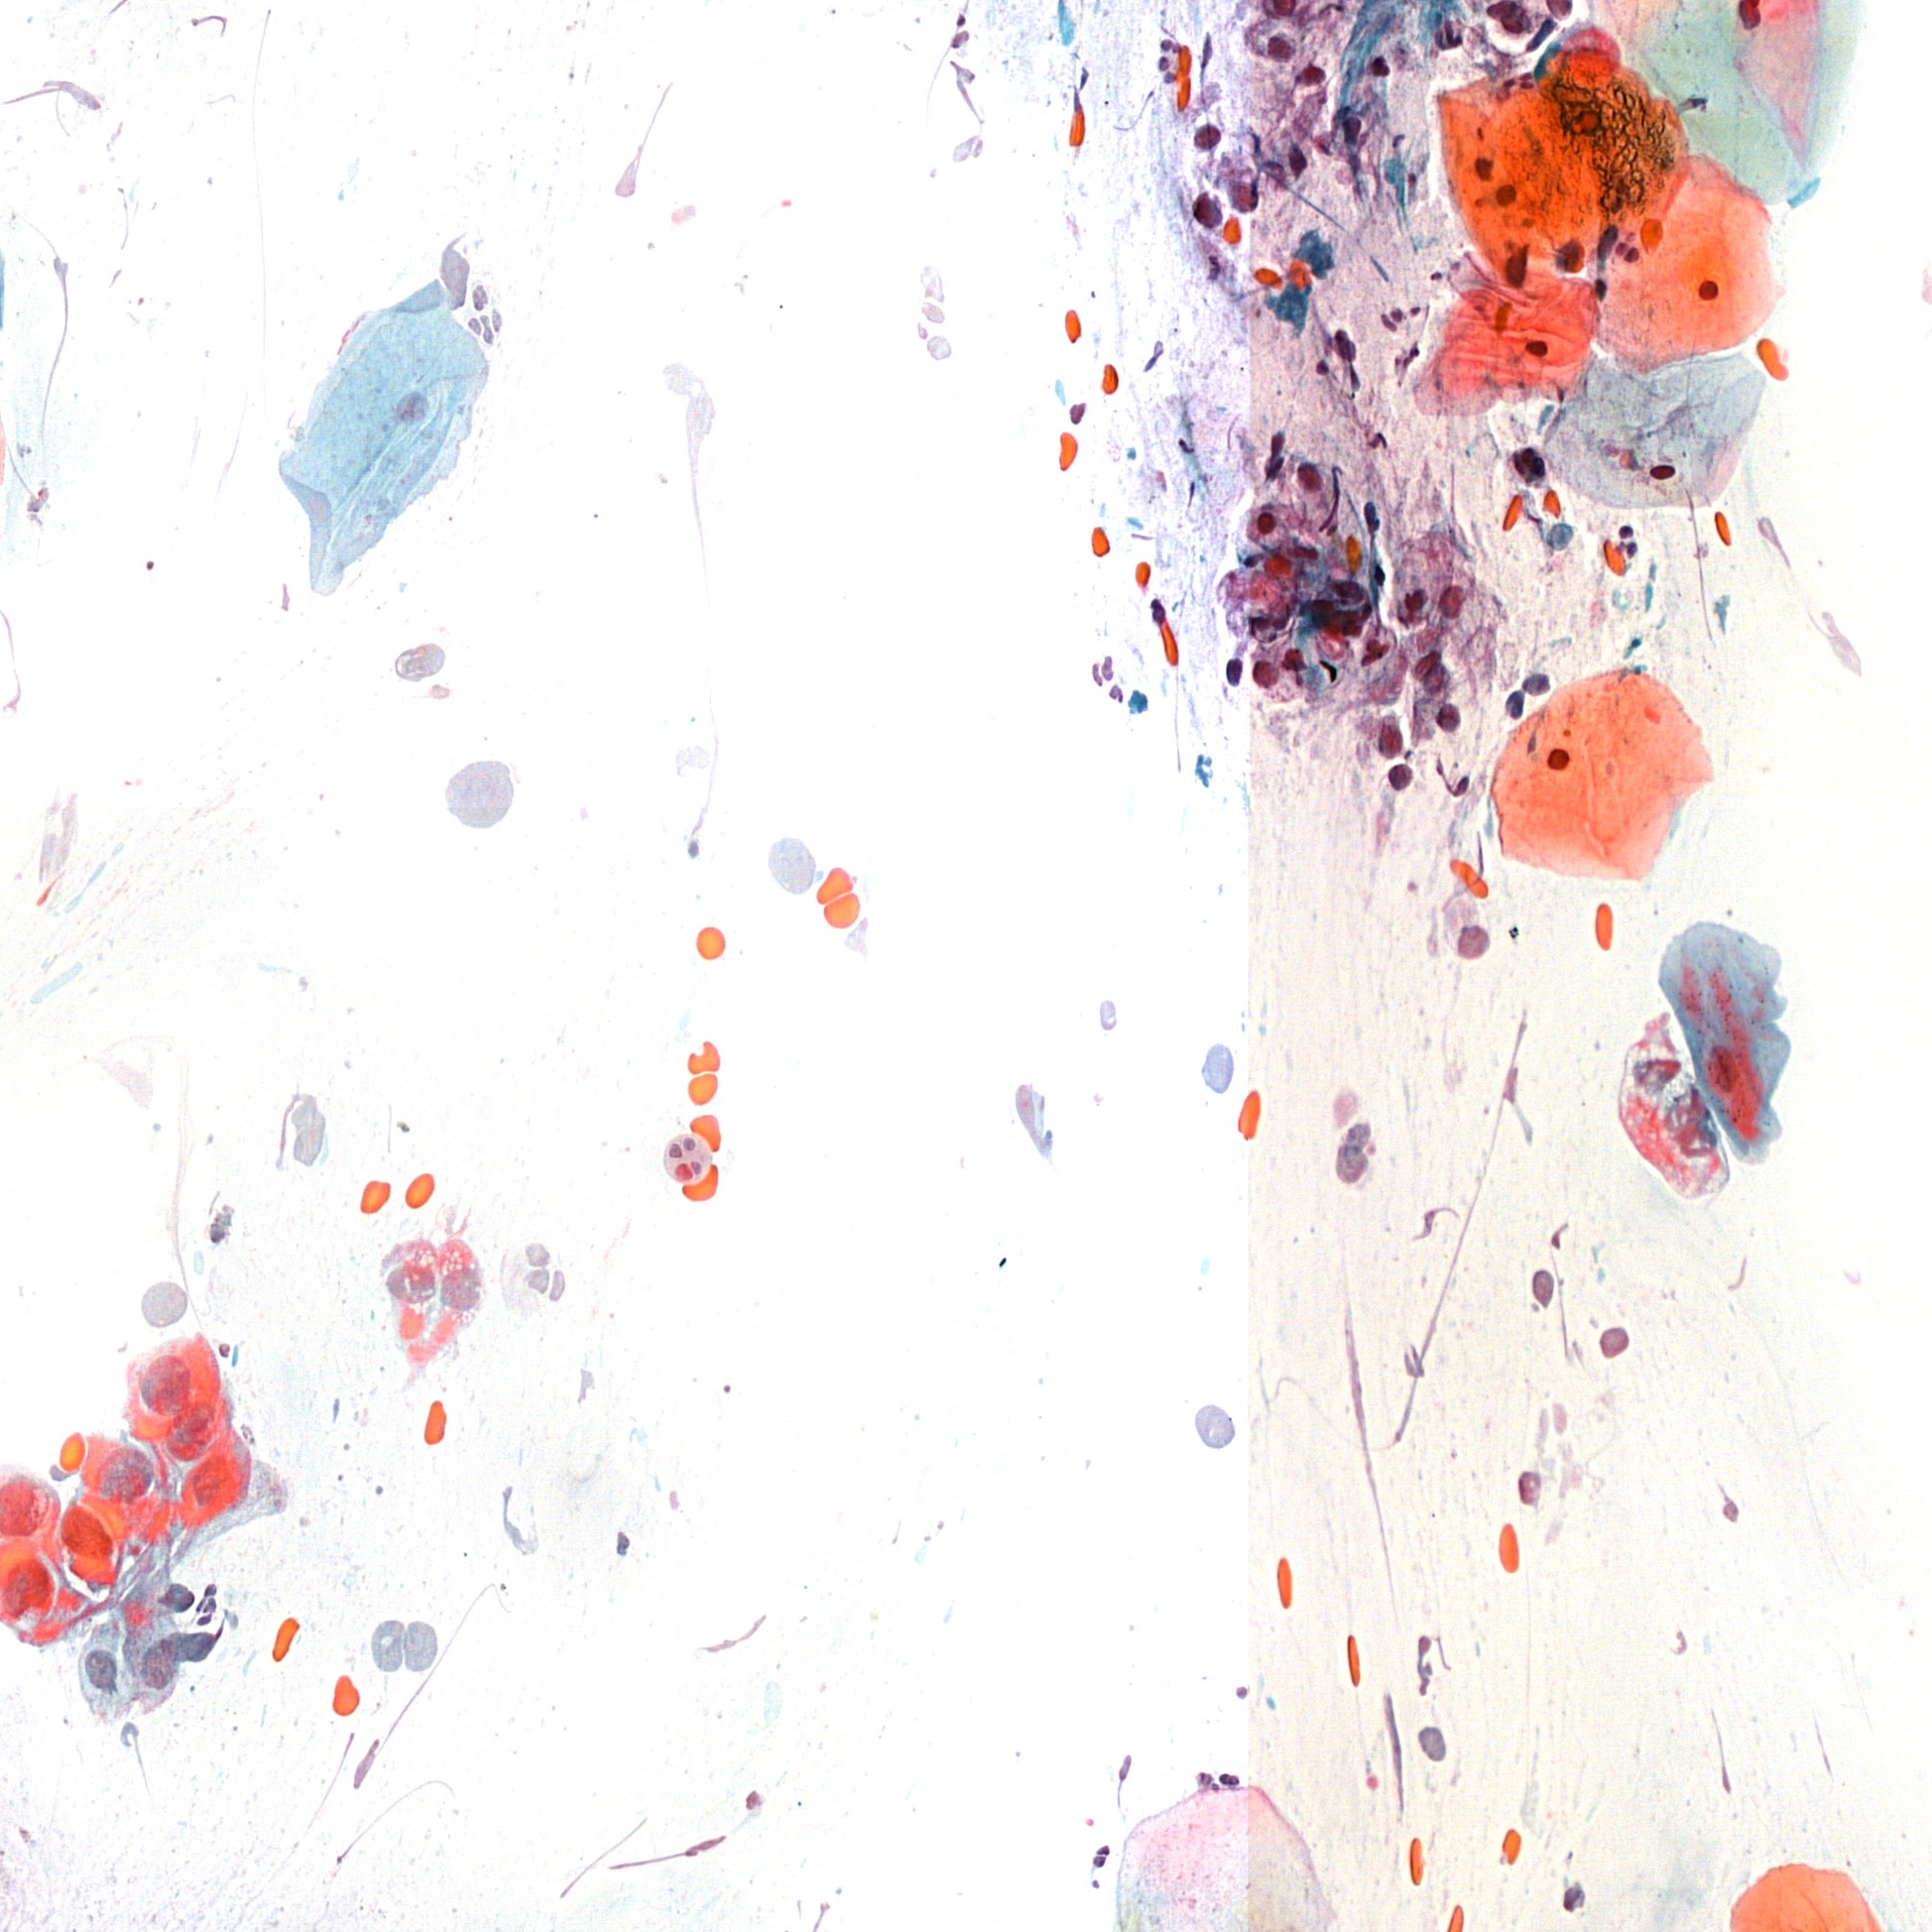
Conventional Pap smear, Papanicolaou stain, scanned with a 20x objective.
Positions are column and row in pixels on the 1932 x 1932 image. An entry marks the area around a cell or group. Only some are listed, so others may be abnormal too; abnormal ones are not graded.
- column 383, row 426: normal cells (NILM)
- column 1705, row 469: normal cells (NILM)
- column 1599, row 781: normal cells (NILM)
- column 193, row 1430: epithelial cell abnormality
- column 69, row 1561: epithelial cell abnormality